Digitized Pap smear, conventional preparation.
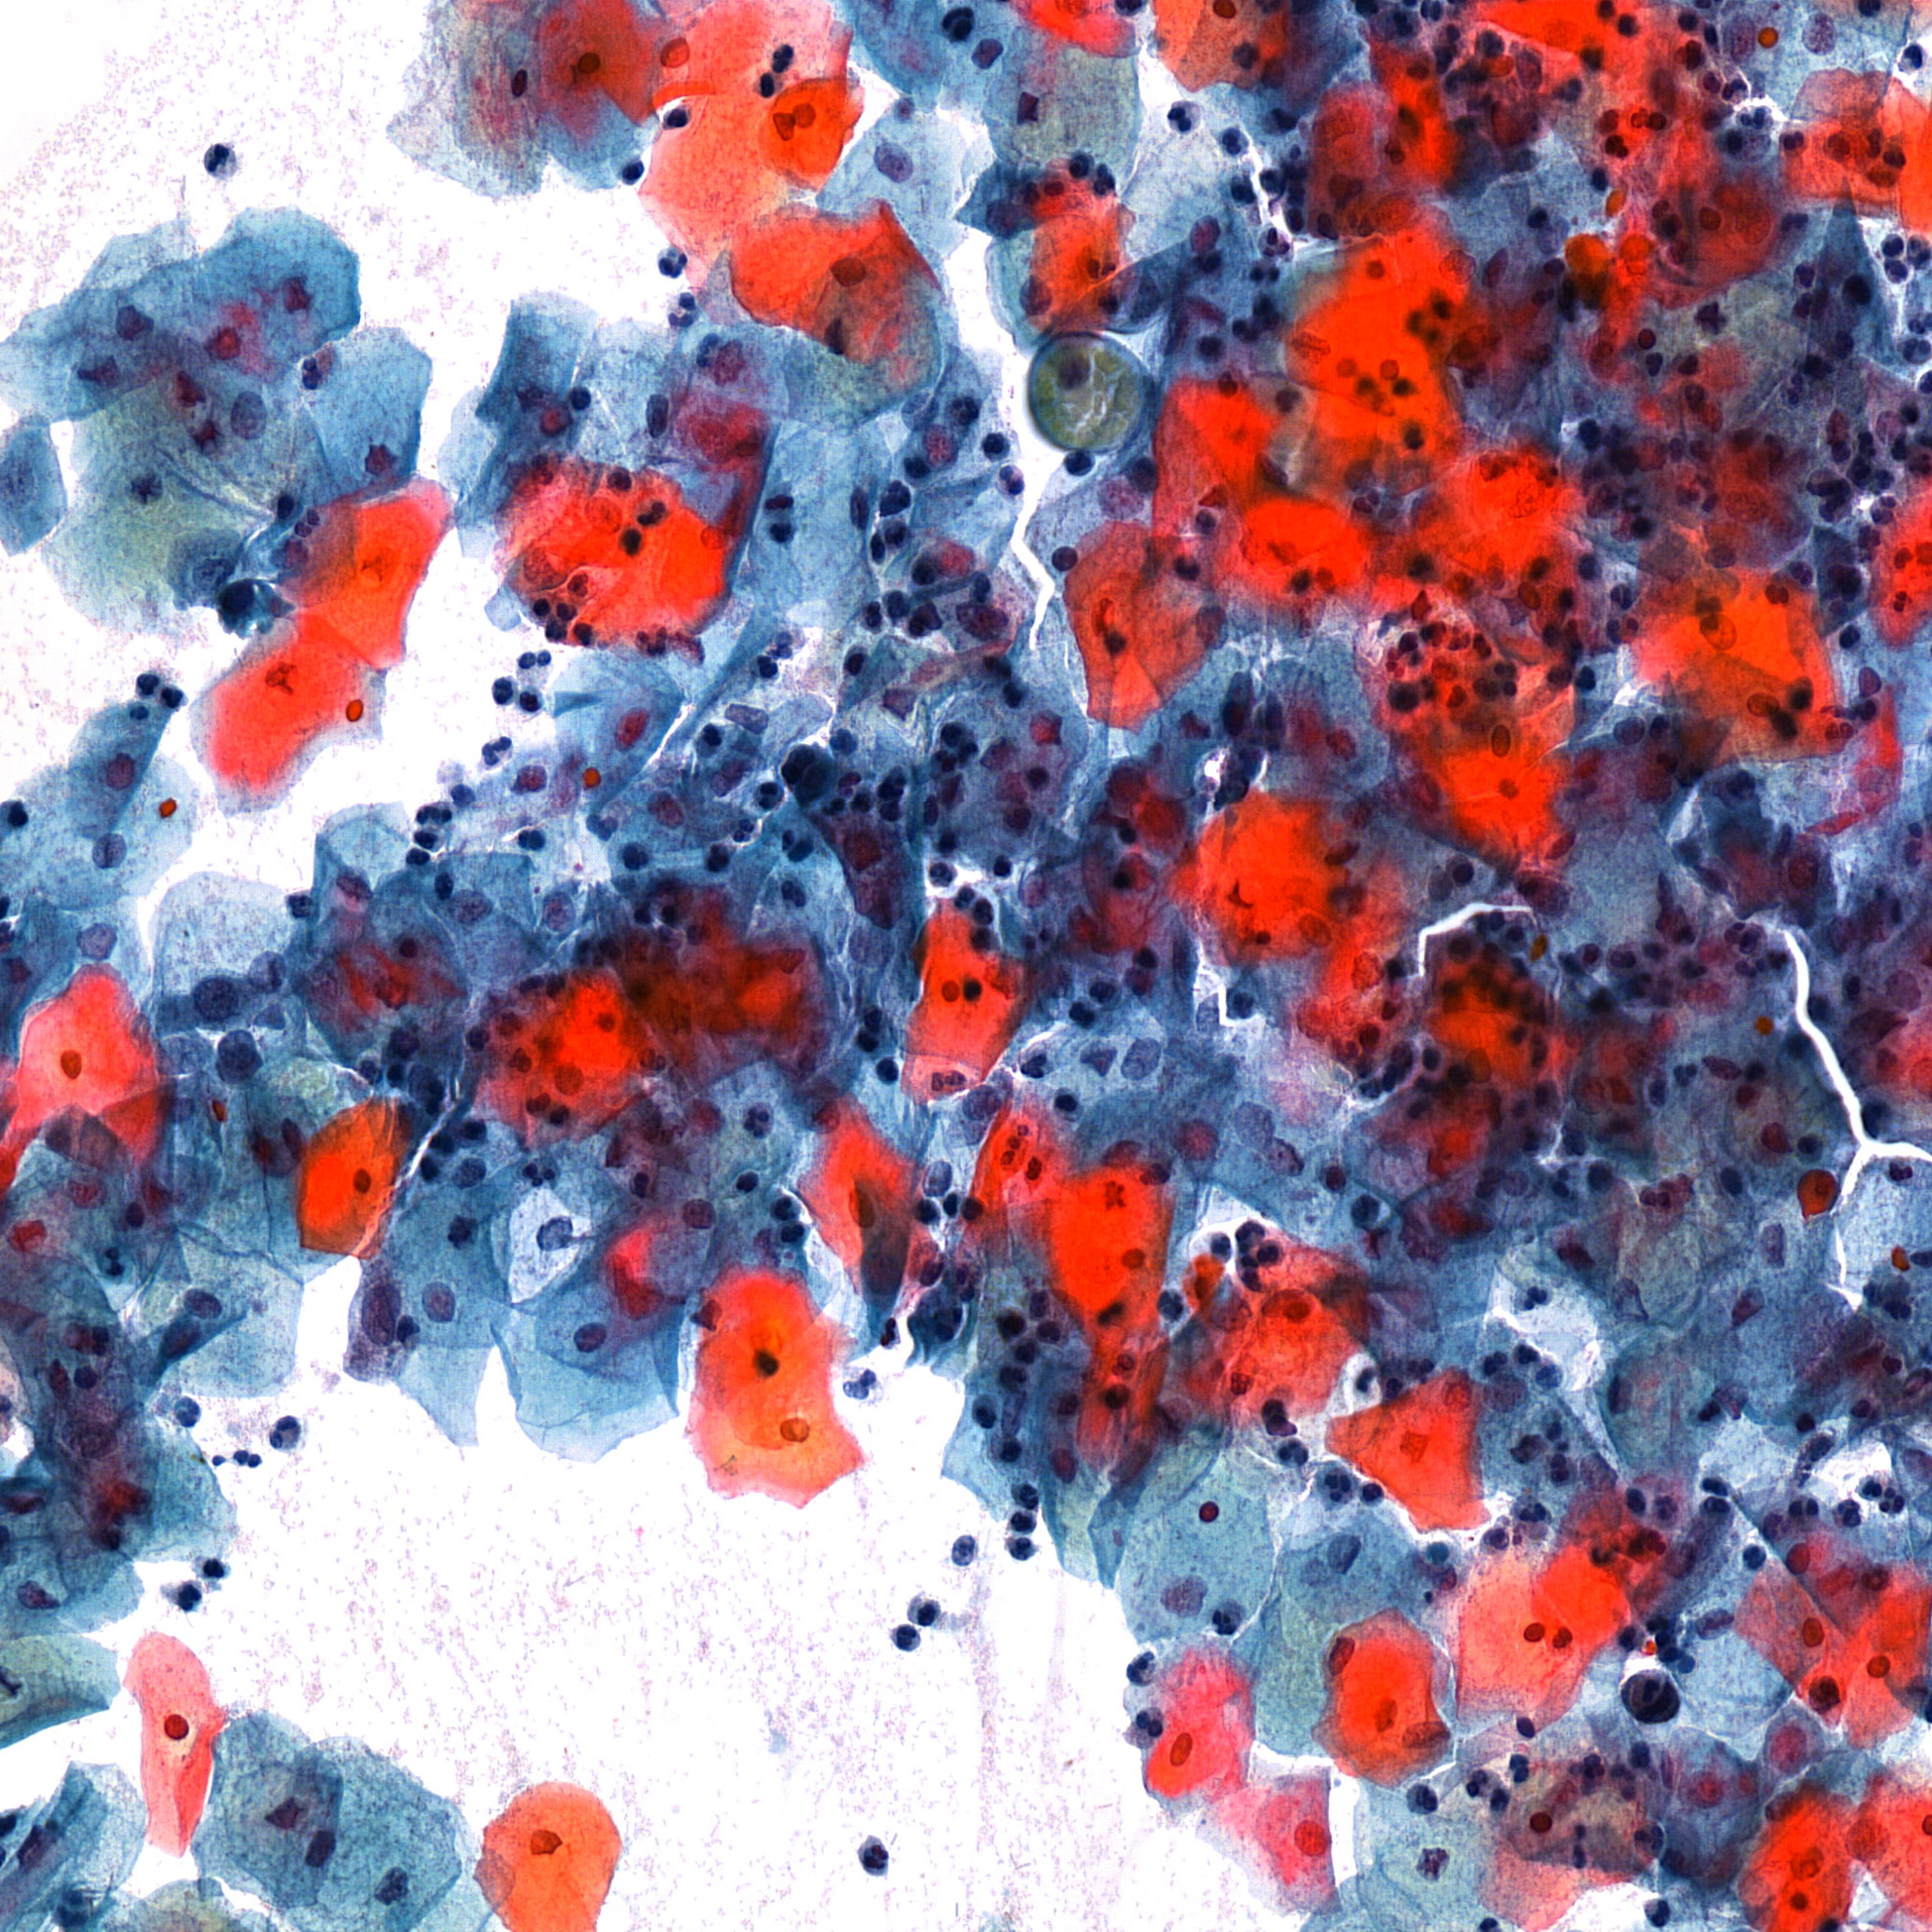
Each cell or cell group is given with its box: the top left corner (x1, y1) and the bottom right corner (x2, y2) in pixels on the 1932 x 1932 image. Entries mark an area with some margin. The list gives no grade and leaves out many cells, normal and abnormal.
1. No epithelial abnormality (NILM): x1=1755, y1=909, x2=1932, y2=1187
2. No epithelial abnormality (NILM): x1=584, y1=1177, x2=956, y2=1599
3. Epithelial cell abnormality: x1=1638, y1=1714, x2=1932, y2=1932